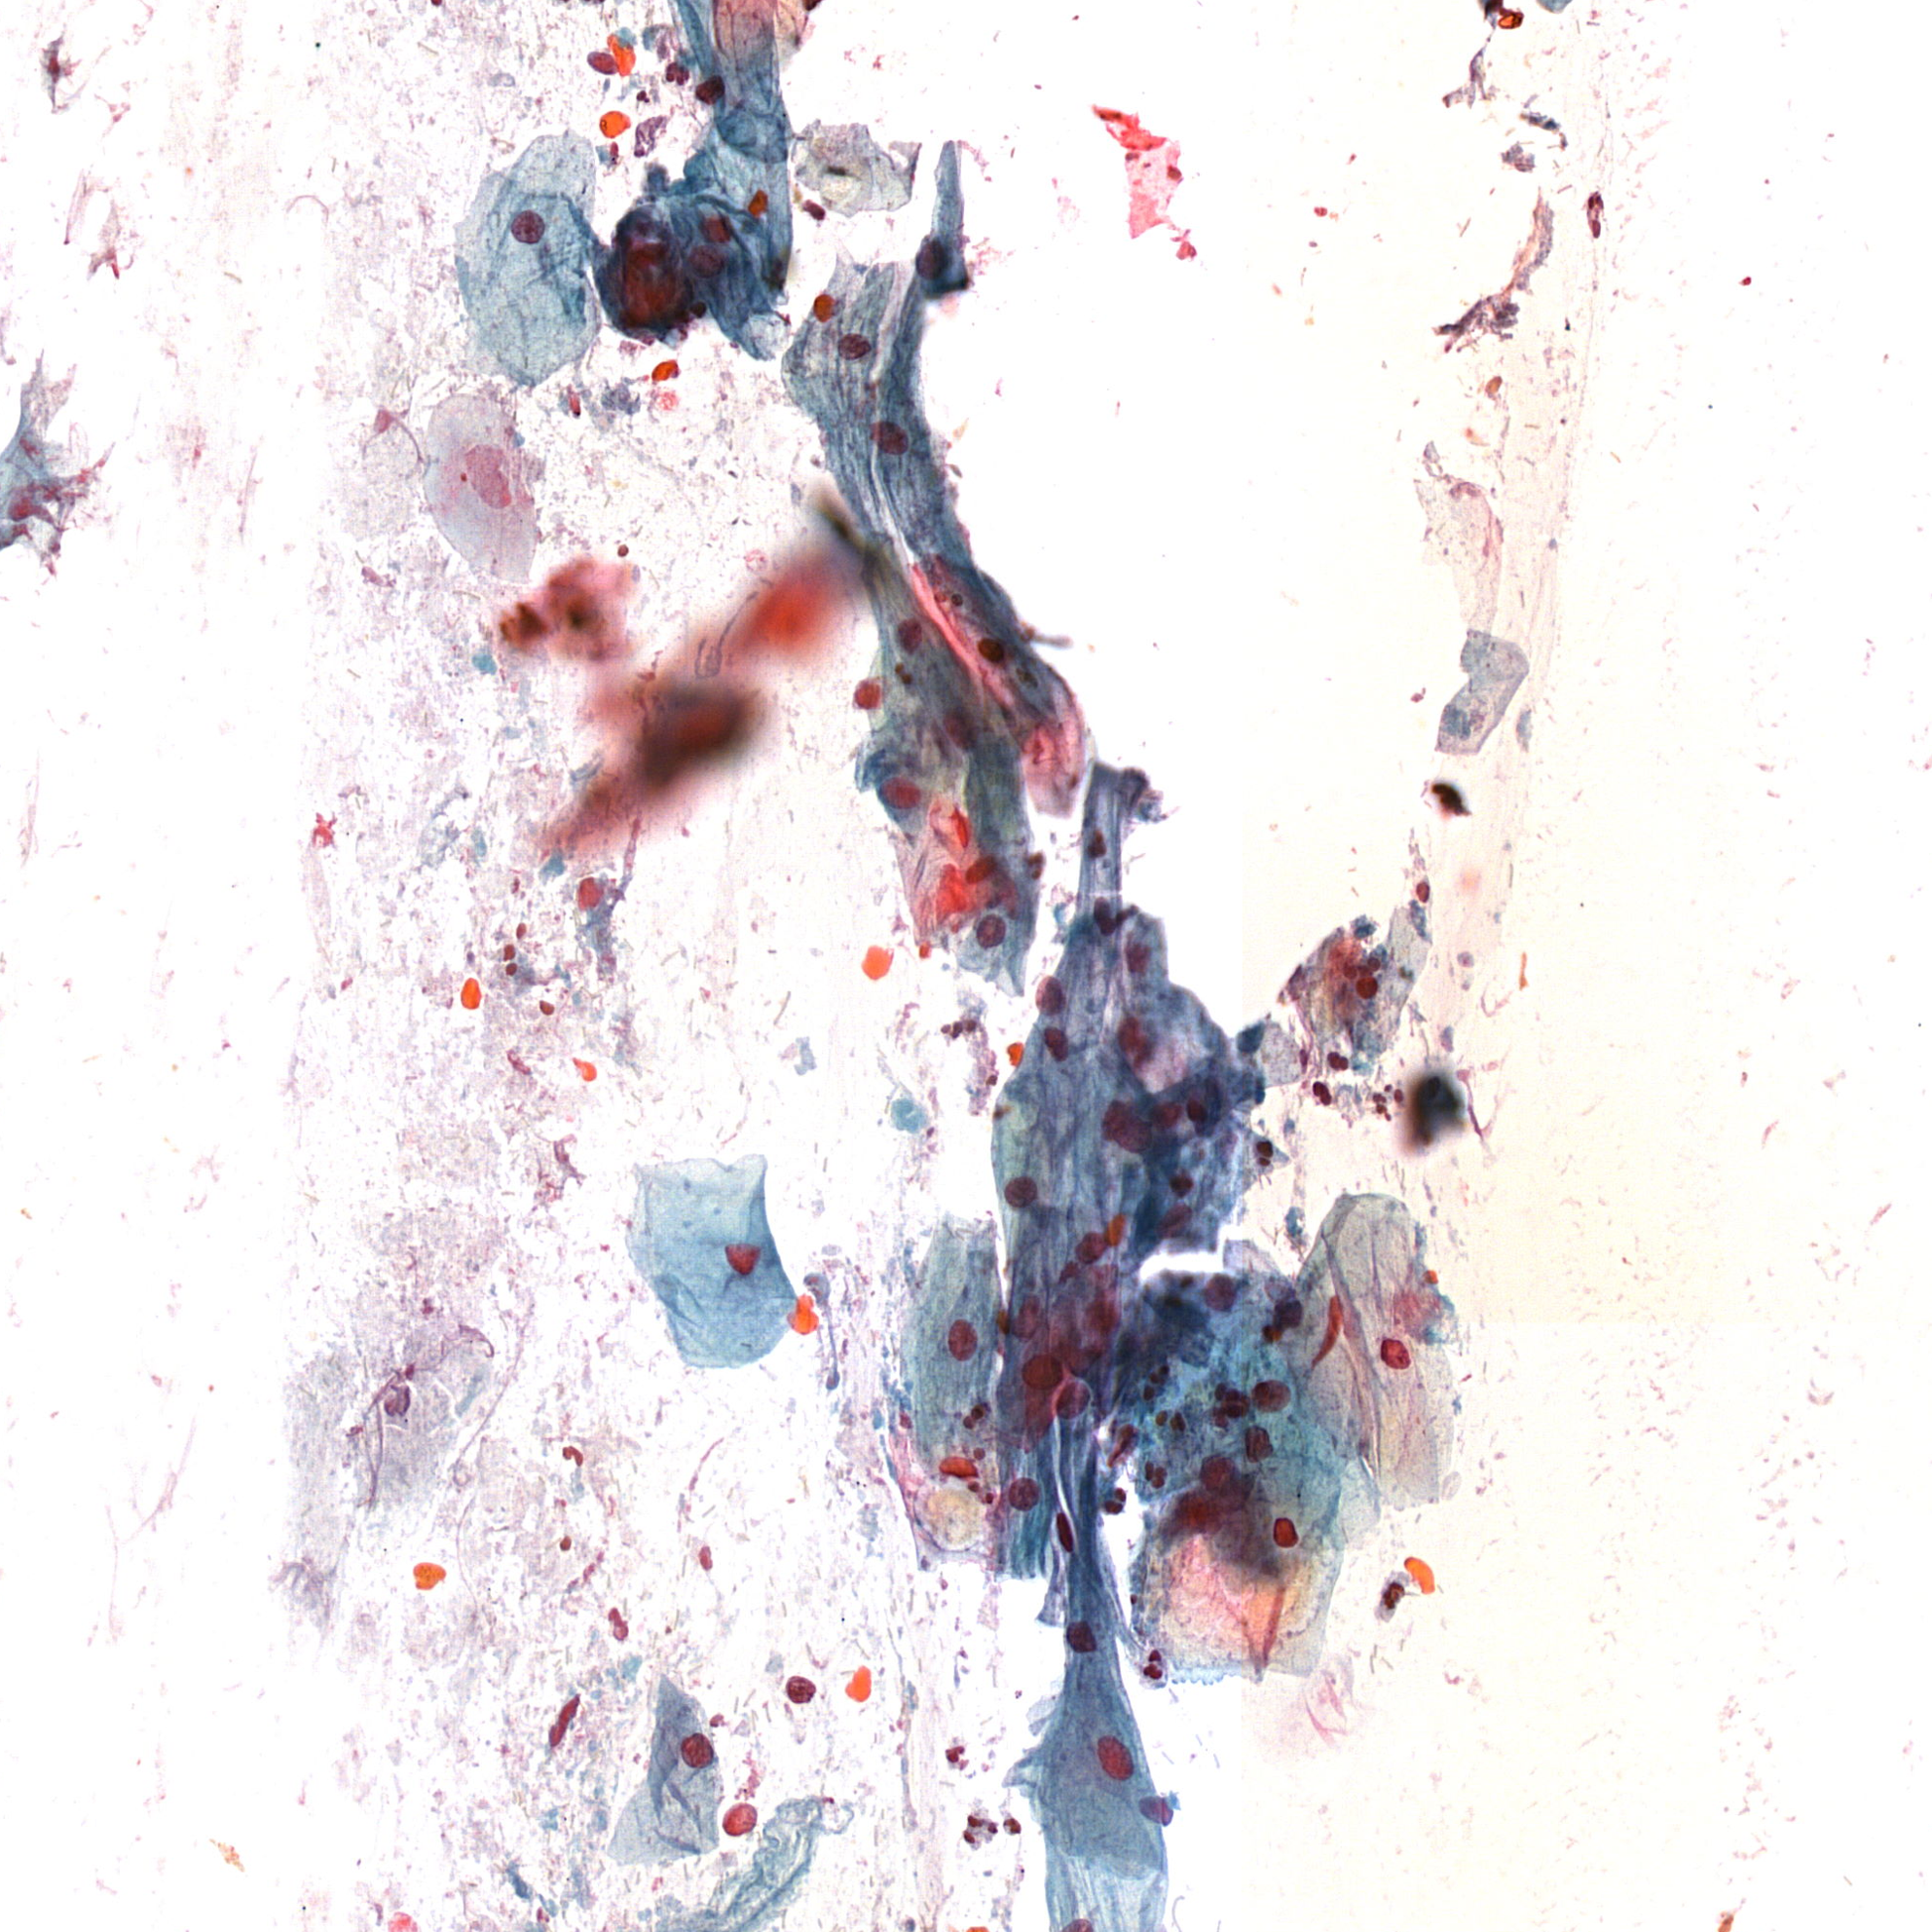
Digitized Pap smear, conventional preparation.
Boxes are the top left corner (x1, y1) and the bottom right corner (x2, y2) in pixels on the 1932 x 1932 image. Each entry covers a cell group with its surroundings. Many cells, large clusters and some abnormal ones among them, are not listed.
1. No epithelial abnormality (NILM): x1=783, y1=462, x2=1168, y2=979
2. No epithelial abnormality (NILM): x1=566, y1=1618, x2=801, y2=1876
3. No epithelial abnormality (NILM): x1=929, y1=1570, x2=1260, y2=1932